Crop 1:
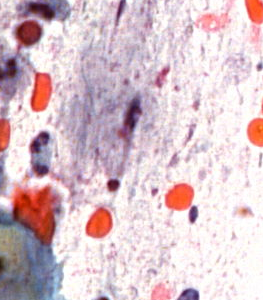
Digitized Pap smear, conventional preparation.
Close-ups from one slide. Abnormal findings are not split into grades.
Read as not interpretable.
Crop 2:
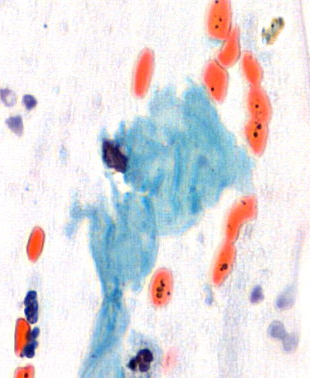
Interpretation: not interpretable.
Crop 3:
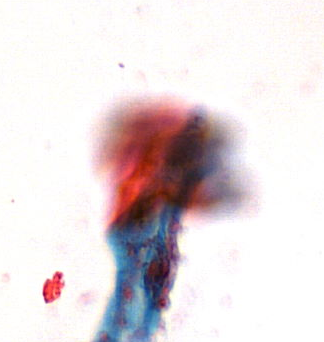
Interpretation: not interpretable.
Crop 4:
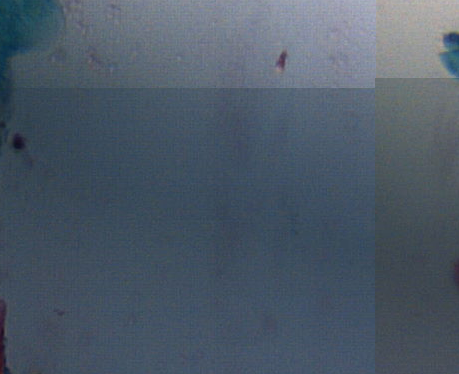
Classified as not interpretable.
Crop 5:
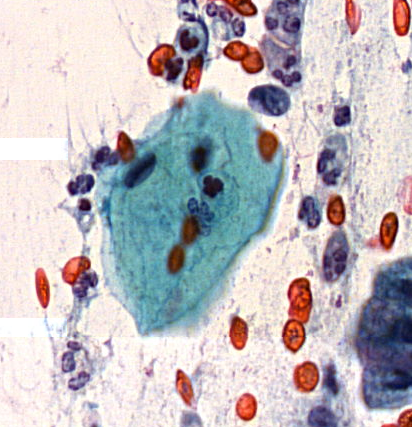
Classified as negative for intraepithelial lesion or malignancy (NILM).
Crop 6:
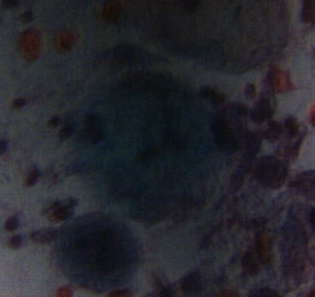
Not interpretable.